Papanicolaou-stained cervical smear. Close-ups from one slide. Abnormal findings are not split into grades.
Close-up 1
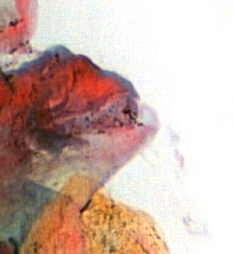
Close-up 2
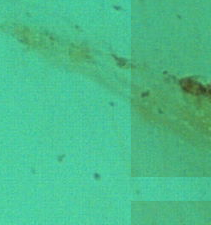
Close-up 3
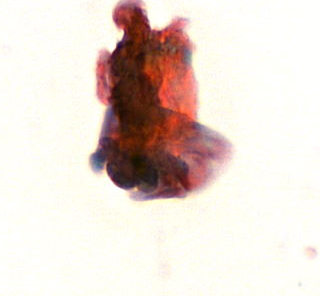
{"close-up_1": "not interpretable", "close-up_2": "not interpretable", "close-up_3": "not interpretable"}